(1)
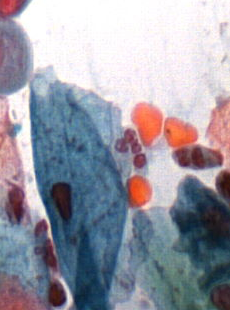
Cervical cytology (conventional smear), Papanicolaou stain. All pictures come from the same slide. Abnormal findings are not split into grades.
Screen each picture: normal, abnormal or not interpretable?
Read as normal, NILM.
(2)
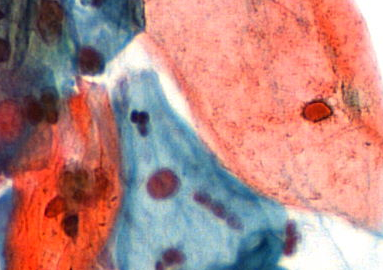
Seen here: normal, NILM.
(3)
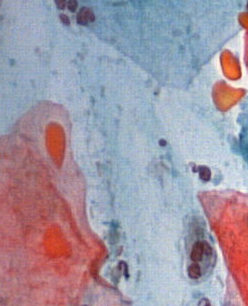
Not suitable for evaluation.
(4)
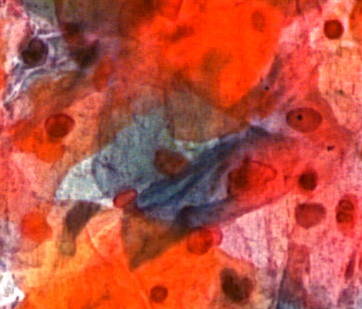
Normal, NILM.